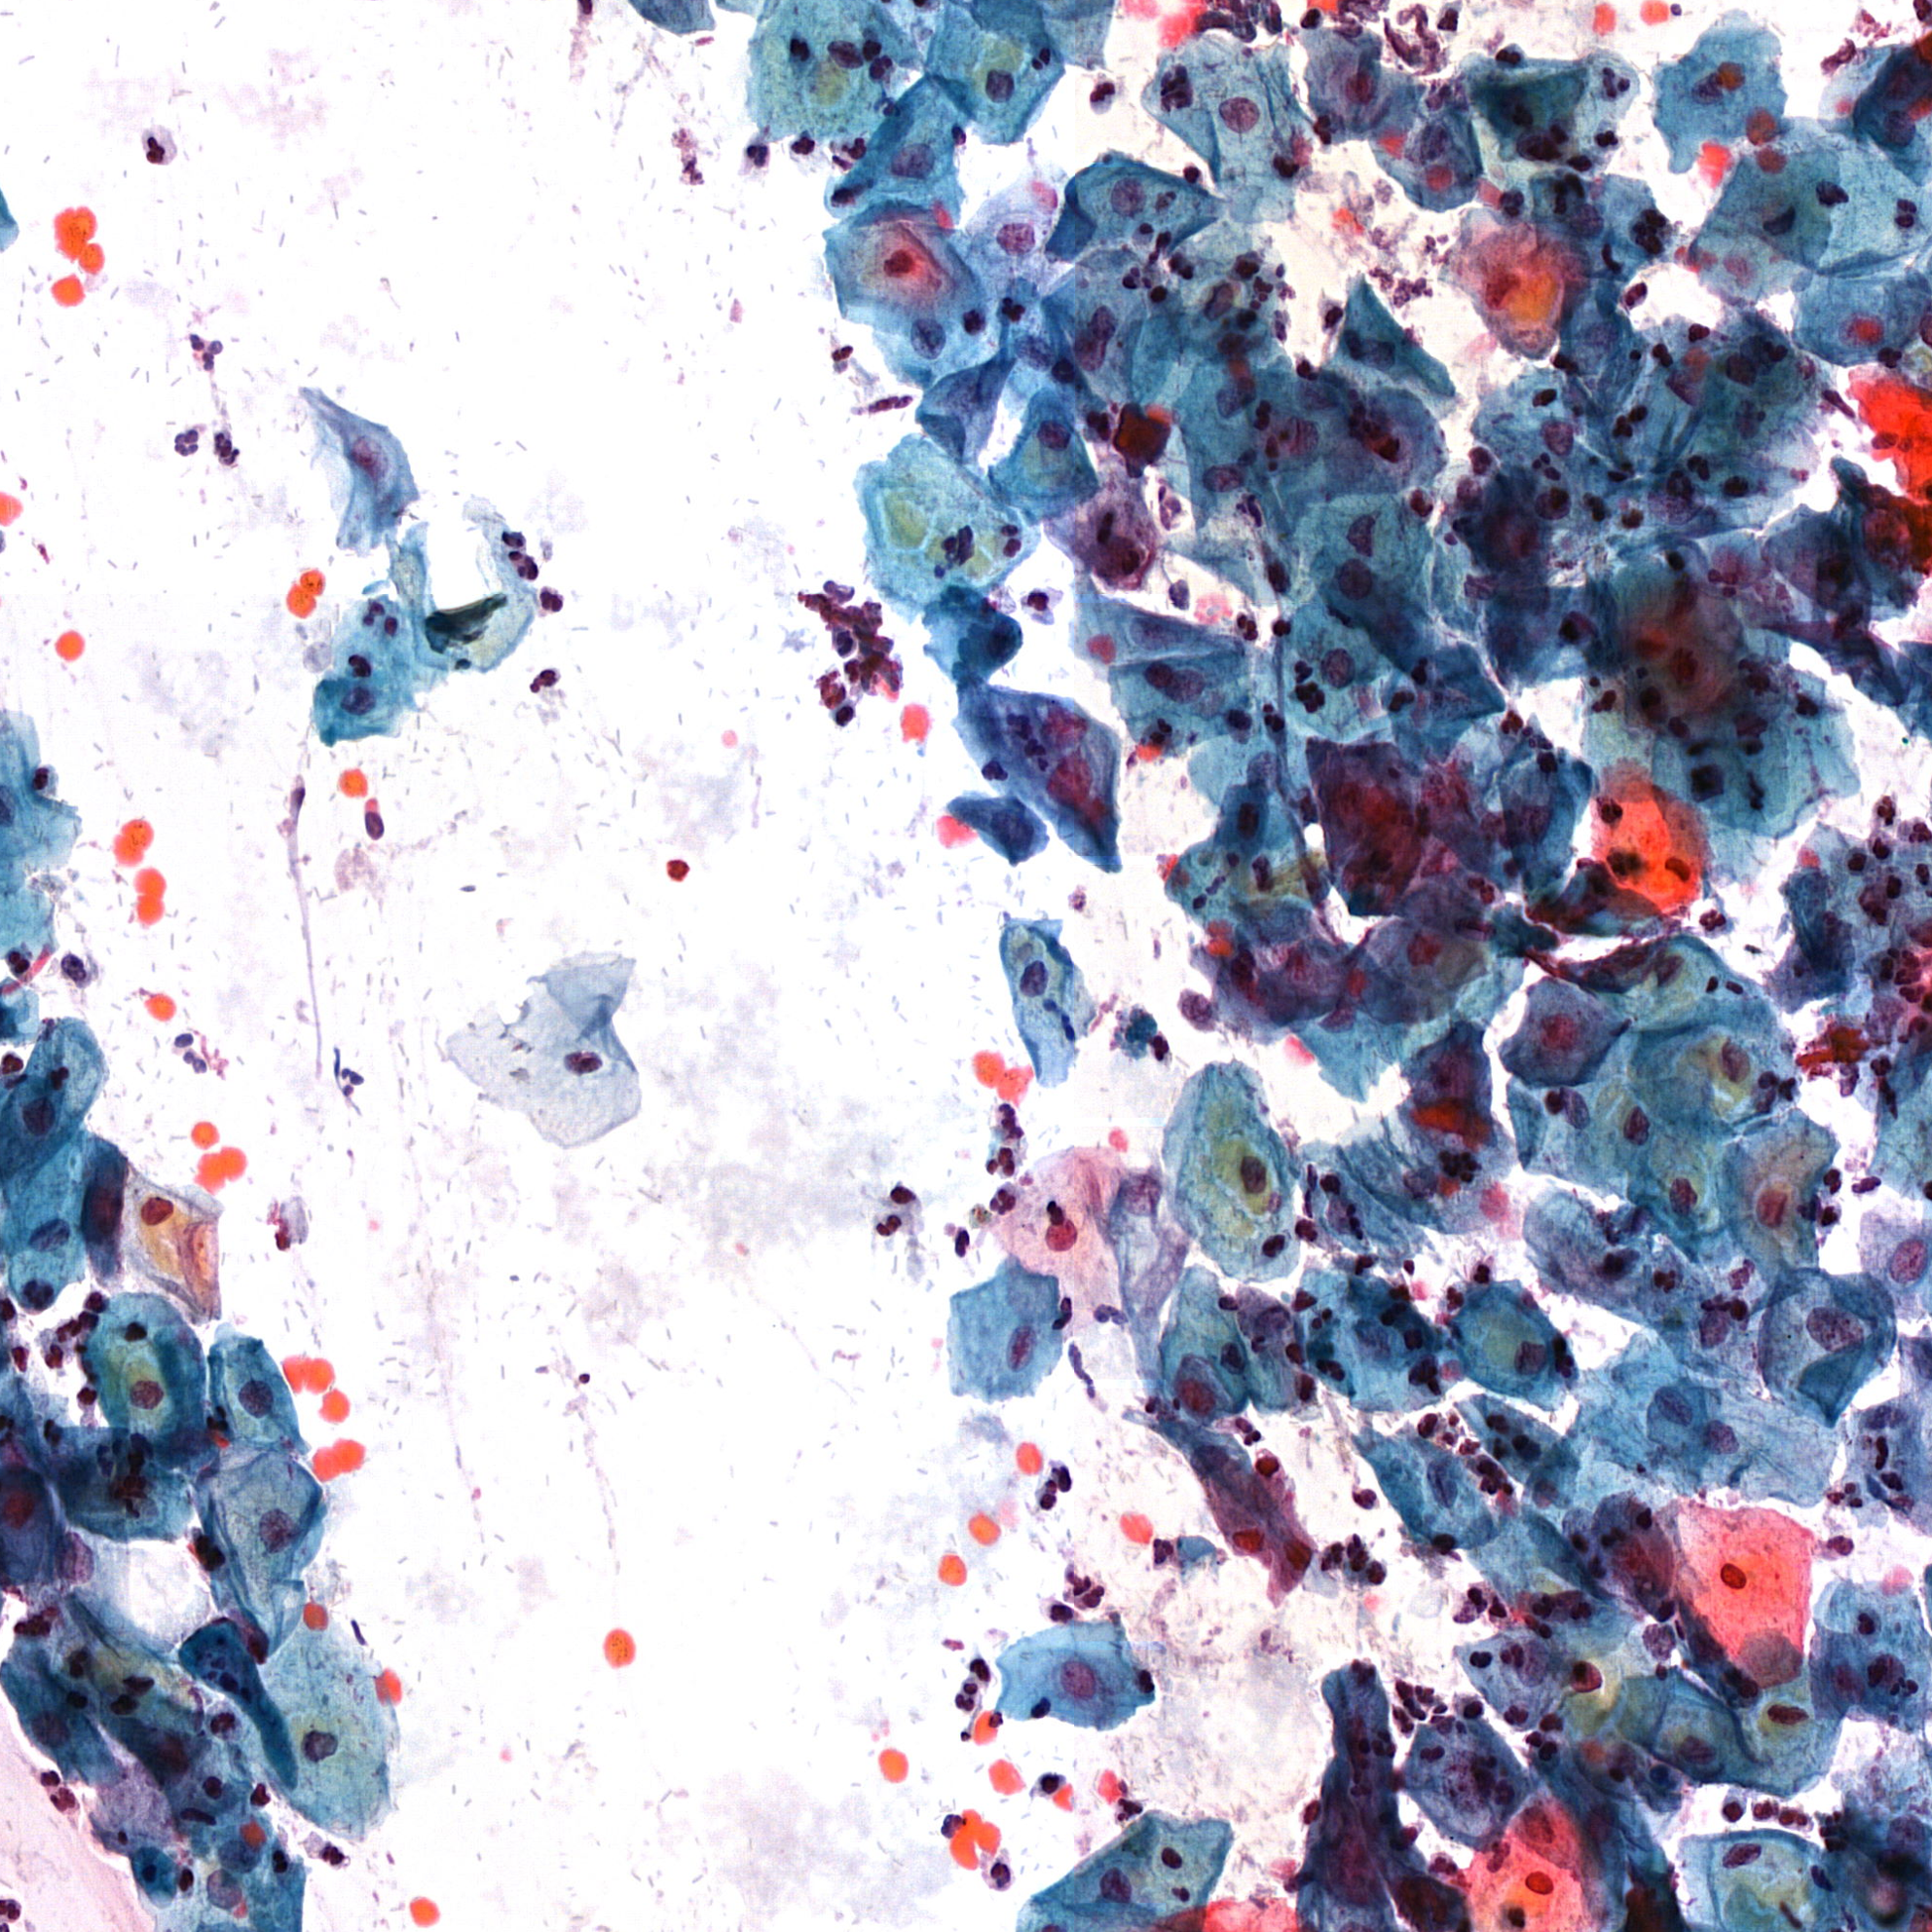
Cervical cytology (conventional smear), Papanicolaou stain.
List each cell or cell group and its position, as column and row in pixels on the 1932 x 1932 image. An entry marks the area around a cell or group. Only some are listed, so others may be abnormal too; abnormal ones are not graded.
- column 671, row 9: not interpretable
- column 1234, row 276: normal, NILM
- column 1735, row 407: normal, NILM
- column 419, row 667: normal, NILM
- column 1748, row 767: normal, NILM
- column 1430, row 988: normal, NILM
- column 1047, row 998: normal, NILM
- column 562, row 1048: normal, NILM
- column 1008, row 1332: normal, NILM
- column 1074, row 1674: normal, NILM
- column 93, row 1685: normal, NILM
- column 1129, row 1877: normal, NILM
- column 1762, row 1889: normal, NILM